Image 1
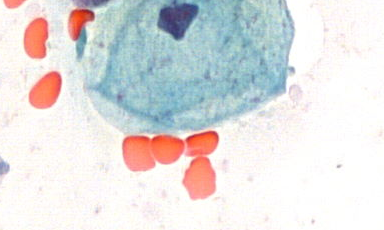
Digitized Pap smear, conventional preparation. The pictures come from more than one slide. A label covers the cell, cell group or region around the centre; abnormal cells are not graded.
Screening result: epithelial cell abnormality
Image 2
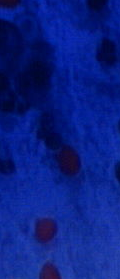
Screening result: unsuitable for assessment
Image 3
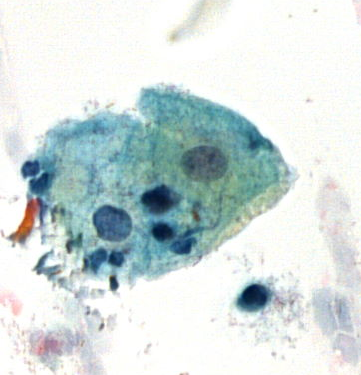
Screening result: normal, NILM